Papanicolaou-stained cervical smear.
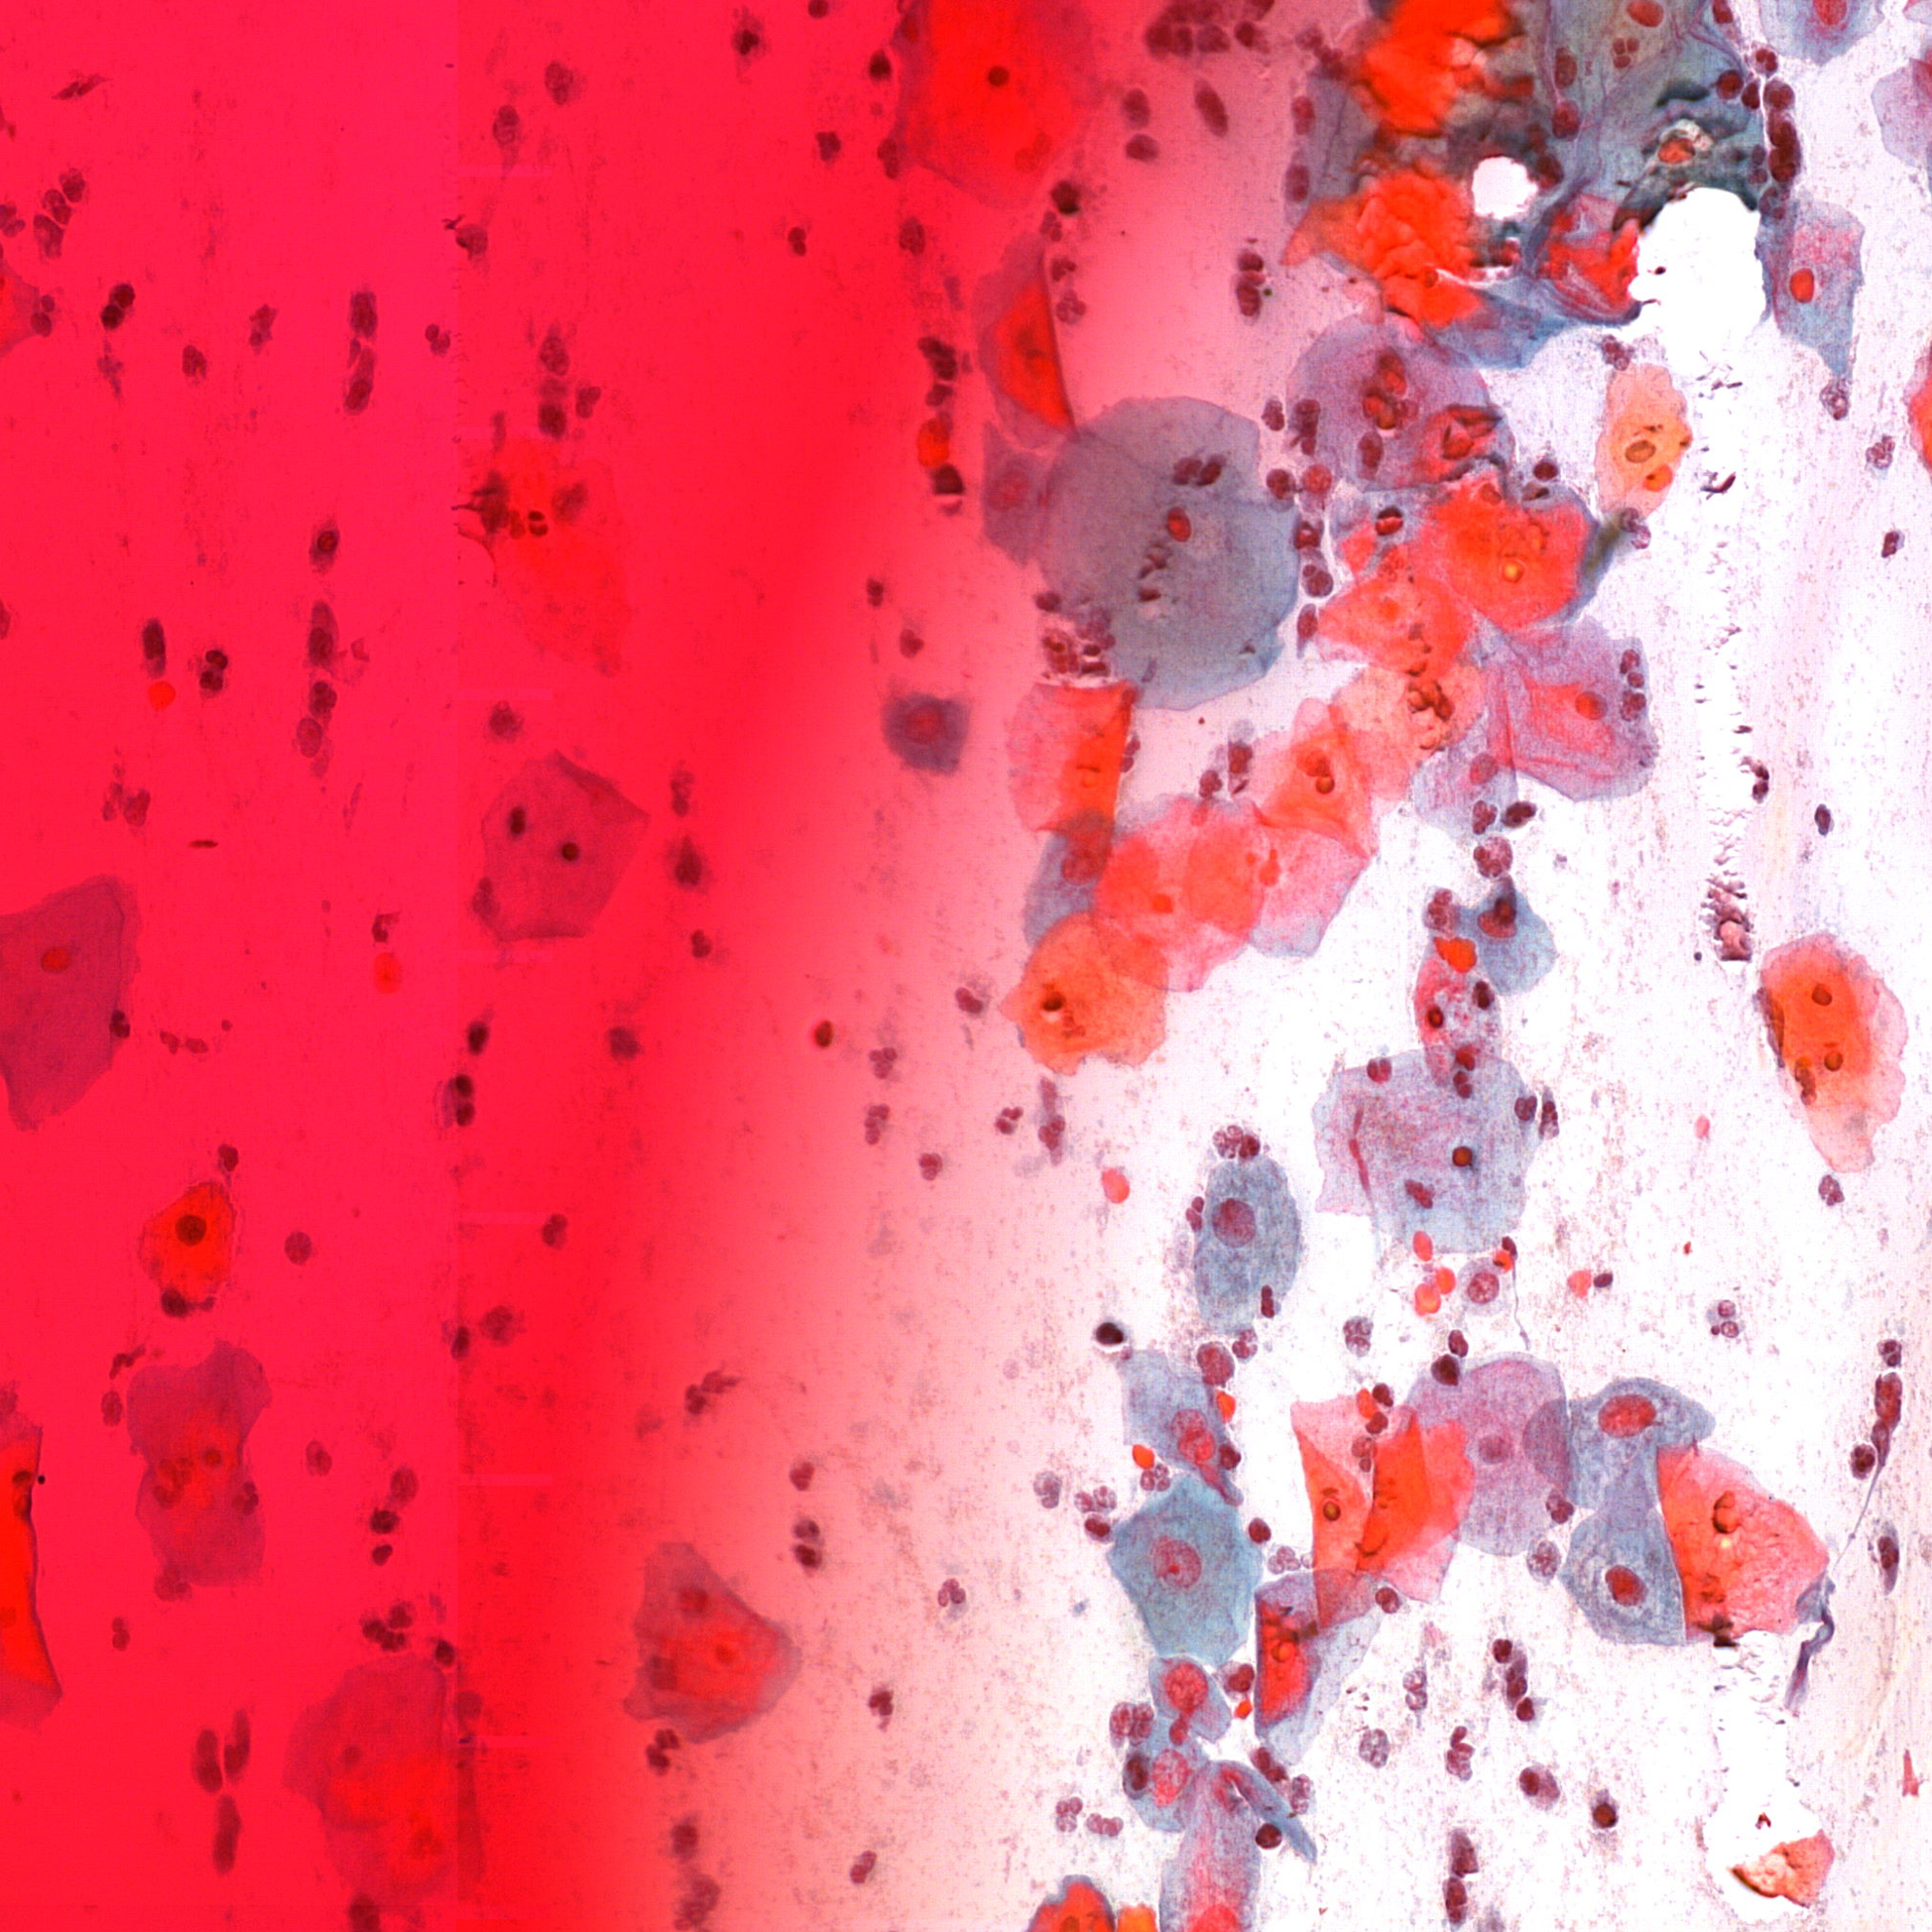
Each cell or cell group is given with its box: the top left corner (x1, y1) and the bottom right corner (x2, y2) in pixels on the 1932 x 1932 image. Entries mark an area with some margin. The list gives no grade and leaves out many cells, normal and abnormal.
Abnormal cells (epithelial cell abnormality): x1=1017, y1=1395, x2=1423, y2=1813
No epithelial abnormality (NILM): x1=1502, y1=263, x2=1789, y2=576; x1=1260, y1=705, x2=1472, y2=925; x1=1660, y1=856, x2=1931, y2=1240; x1=1207, y1=1309, x2=1604, y2=1653